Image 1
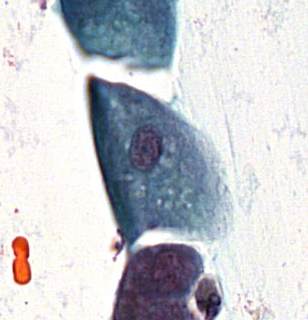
Digitized Pap smear, conventional preparation.
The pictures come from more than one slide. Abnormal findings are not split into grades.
Classified as no epithelial abnormality (NILM).
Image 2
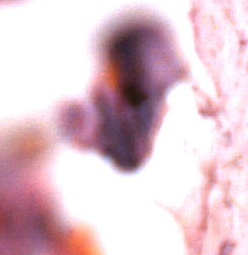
Unsuitable for assessment.
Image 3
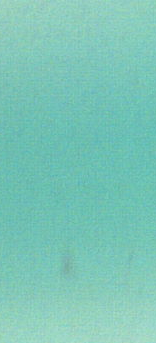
Read as unsuitable for assessment.
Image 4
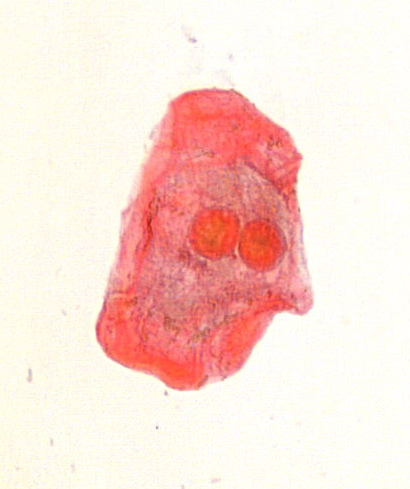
Classified as epithelial cell abnormality.
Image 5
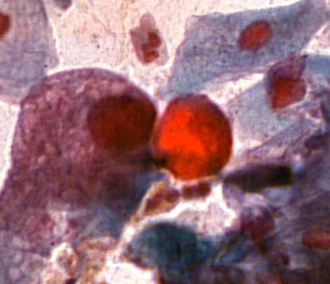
Interpretation: epithelial cell abnormality.